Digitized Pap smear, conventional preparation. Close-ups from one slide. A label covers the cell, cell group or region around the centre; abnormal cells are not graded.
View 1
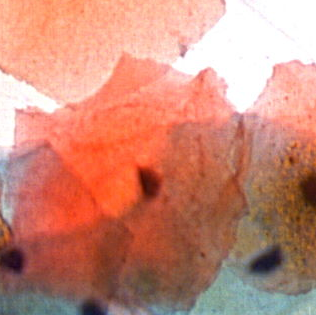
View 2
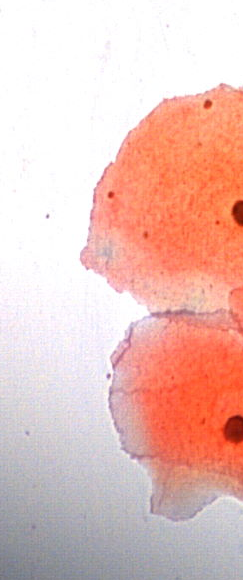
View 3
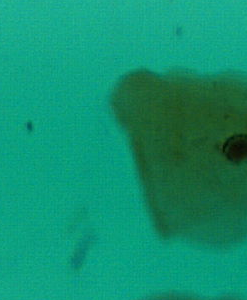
View 1: normal cells (NILM)
View 2: normal cells (NILM)
View 3: normal cells (NILM)